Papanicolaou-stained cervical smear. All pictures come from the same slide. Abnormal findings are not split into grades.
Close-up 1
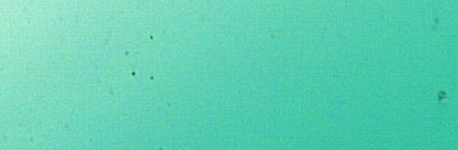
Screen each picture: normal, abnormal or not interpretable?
Not interpretable.
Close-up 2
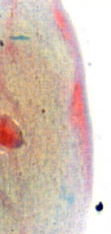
Interpretation: not interpretable.
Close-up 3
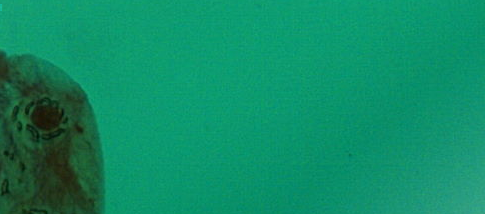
Read as not interpretable.
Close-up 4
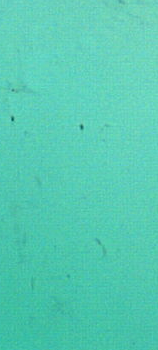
Read as not interpretable.
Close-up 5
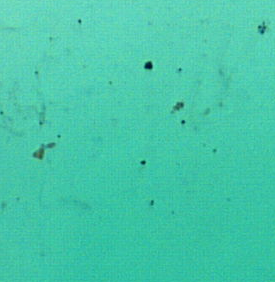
Classified as not interpretable.